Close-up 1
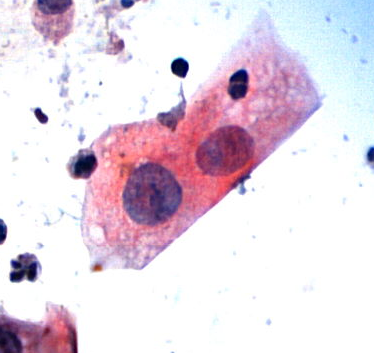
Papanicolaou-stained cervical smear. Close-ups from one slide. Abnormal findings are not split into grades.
Interpretation: abnormal epithelial cells.
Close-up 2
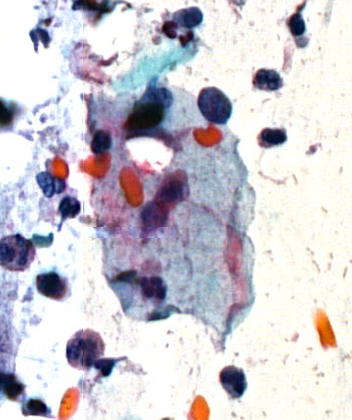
Seen here: negative for intraepithelial lesion or malignancy (NILM).
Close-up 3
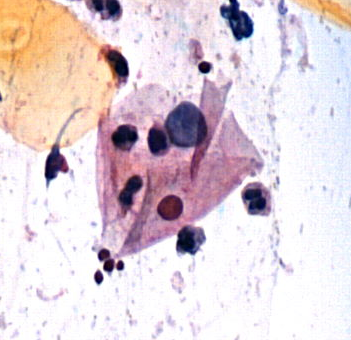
Seen here: negative for intraepithelial lesion or malignancy (NILM).
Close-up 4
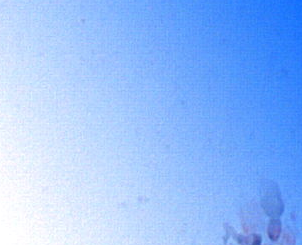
Read as not suitable for evaluation.